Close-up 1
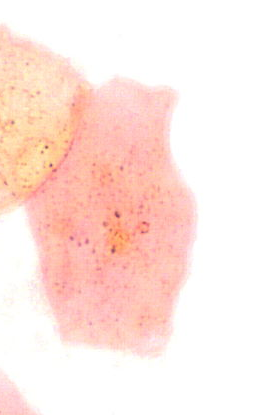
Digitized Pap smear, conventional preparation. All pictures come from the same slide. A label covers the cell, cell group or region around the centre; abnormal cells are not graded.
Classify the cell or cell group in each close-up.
Seen here: unsuitable for assessment.
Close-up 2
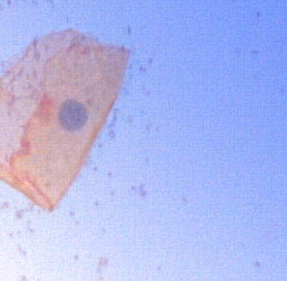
Normal, NILM.
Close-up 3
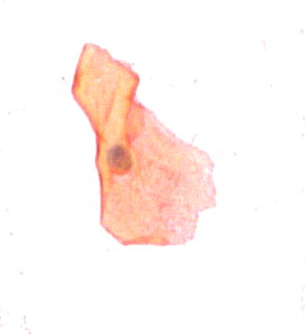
Normal, NILM.
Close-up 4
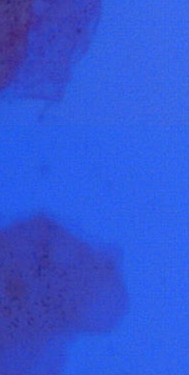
Seen here: unsuitable for assessment.
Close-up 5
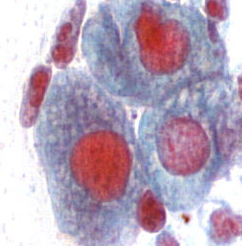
Seen here: epithelial cell abnormality.
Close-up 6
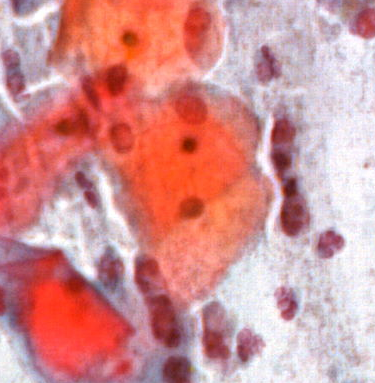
Classified as normal, NILM.
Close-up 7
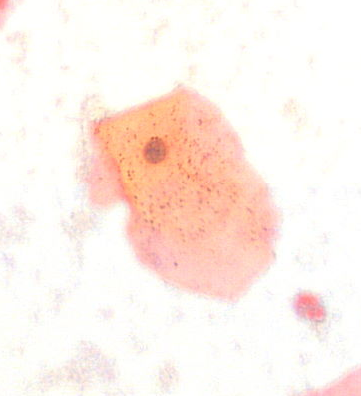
Classified as normal, NILM.
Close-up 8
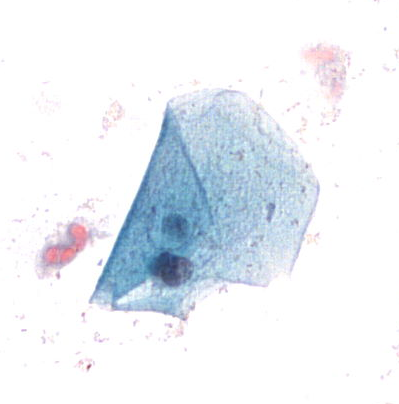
Read as normal, NILM.